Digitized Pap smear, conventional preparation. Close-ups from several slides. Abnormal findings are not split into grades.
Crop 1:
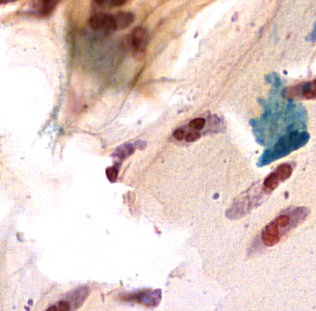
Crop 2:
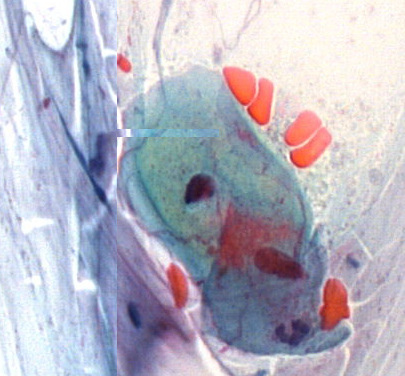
Crop 1: not interpretable
Crop 2: no epithelial abnormality (NILM)